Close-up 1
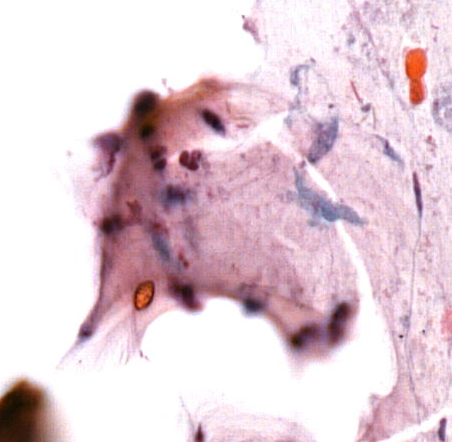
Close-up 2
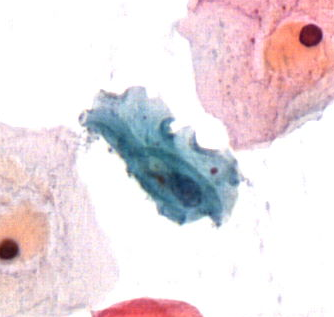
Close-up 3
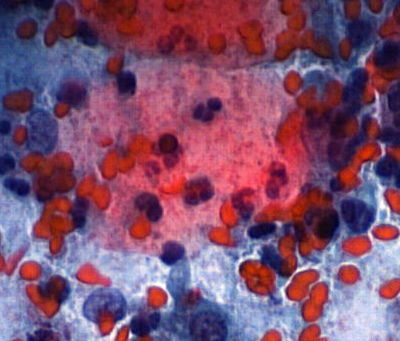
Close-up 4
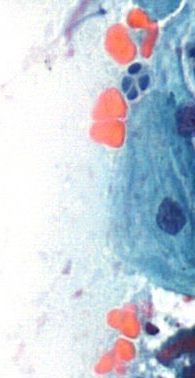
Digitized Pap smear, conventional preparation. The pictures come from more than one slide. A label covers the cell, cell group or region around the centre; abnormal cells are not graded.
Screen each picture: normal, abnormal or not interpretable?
Close-up 1: not interpretable
Close-up 2: normal, NILM
Close-up 3: not interpretable
Close-up 4: normal, NILM